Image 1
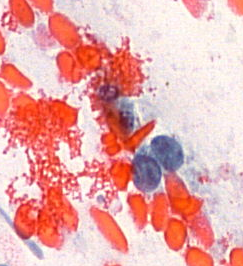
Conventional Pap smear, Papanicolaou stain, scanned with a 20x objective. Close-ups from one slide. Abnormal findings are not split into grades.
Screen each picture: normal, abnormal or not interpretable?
Read as not suitable for evaluation.
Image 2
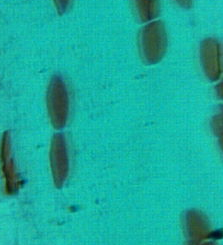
Read as not suitable for evaluation.
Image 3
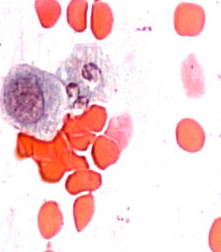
Read as not suitable for evaluation.
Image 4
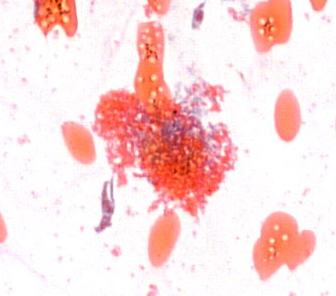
Interpretation: not suitable for evaluation.
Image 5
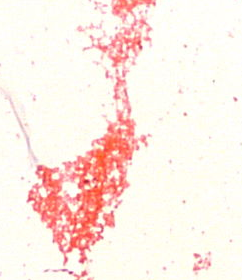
Seen here: not suitable for evaluation.
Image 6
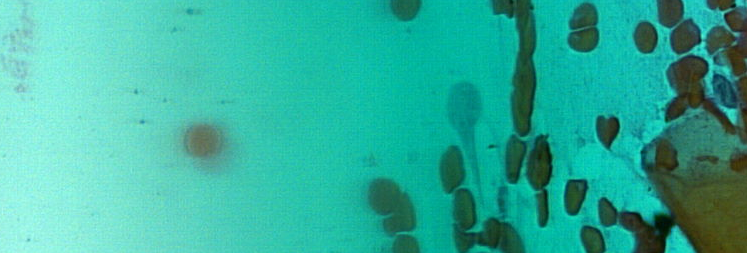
Classified as not suitable for evaluation.